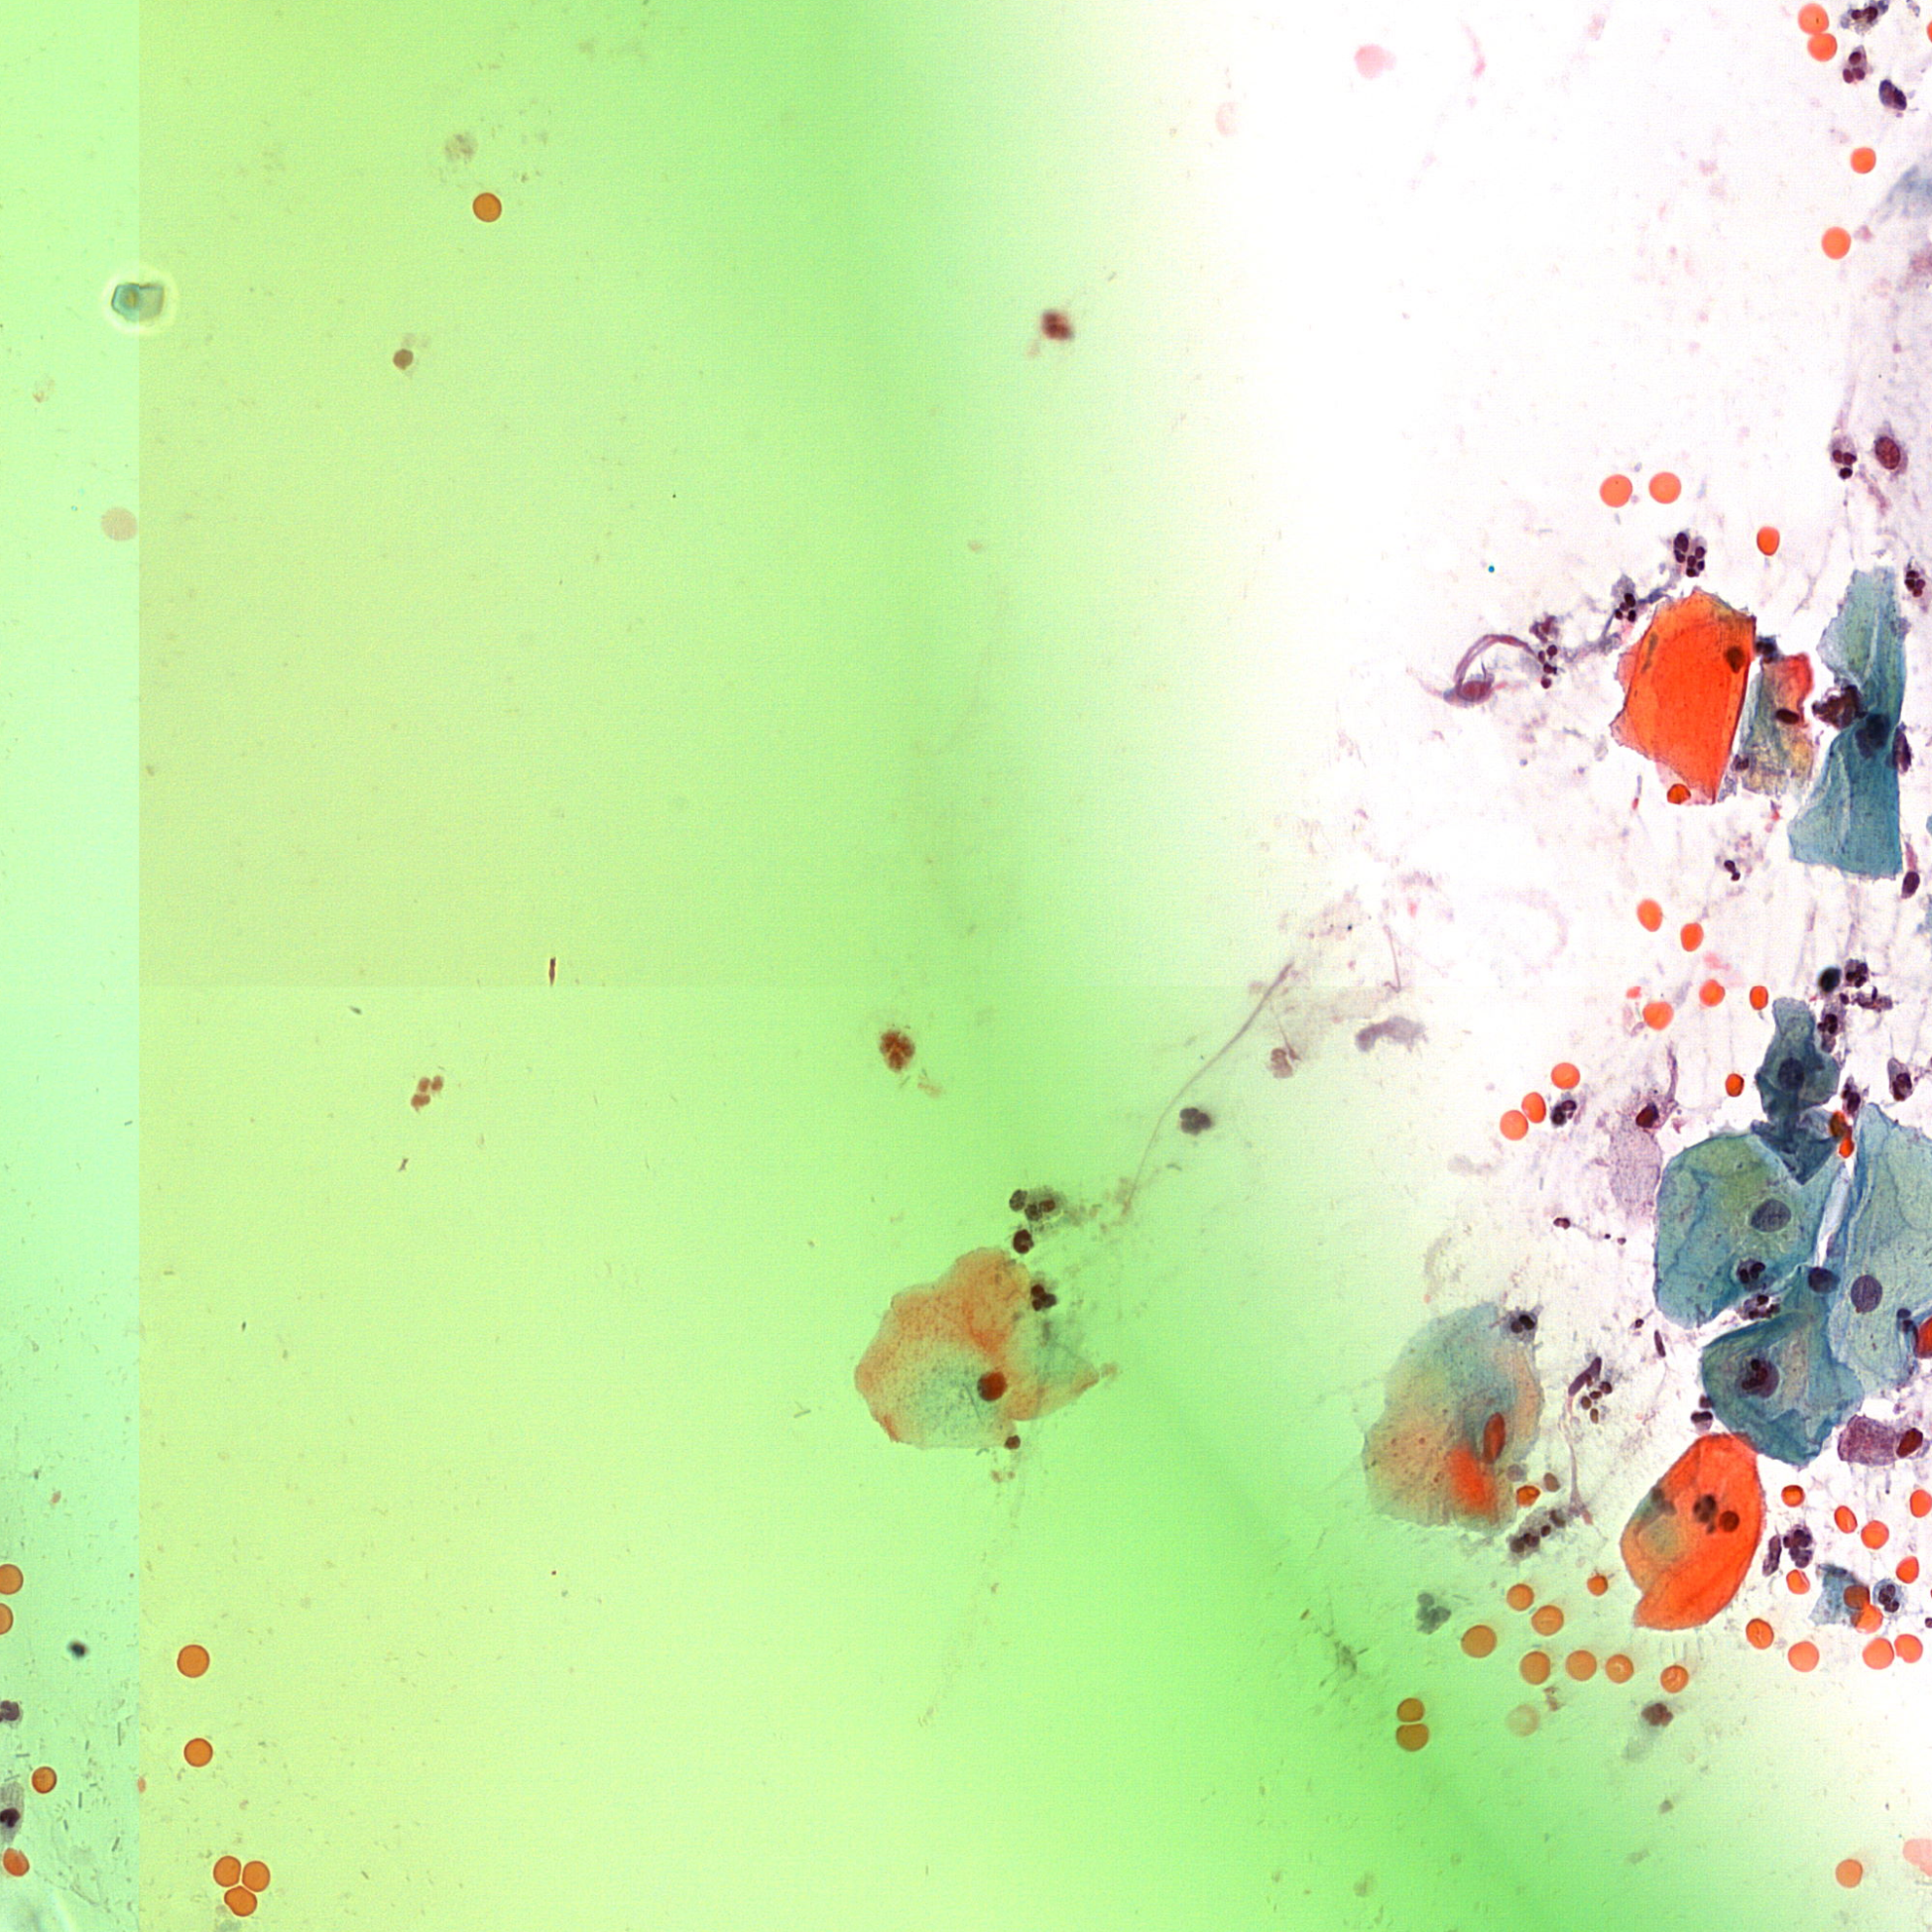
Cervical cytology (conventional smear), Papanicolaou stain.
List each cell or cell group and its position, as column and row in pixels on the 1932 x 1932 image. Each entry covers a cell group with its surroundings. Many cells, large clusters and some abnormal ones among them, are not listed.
- column 1688, row 703: no epithelial abnormality (NILM)
- column 1725, row 1236: no epithelial abnormality (NILM)
- column 1498, row 1372: no epithelial abnormality (NILM)